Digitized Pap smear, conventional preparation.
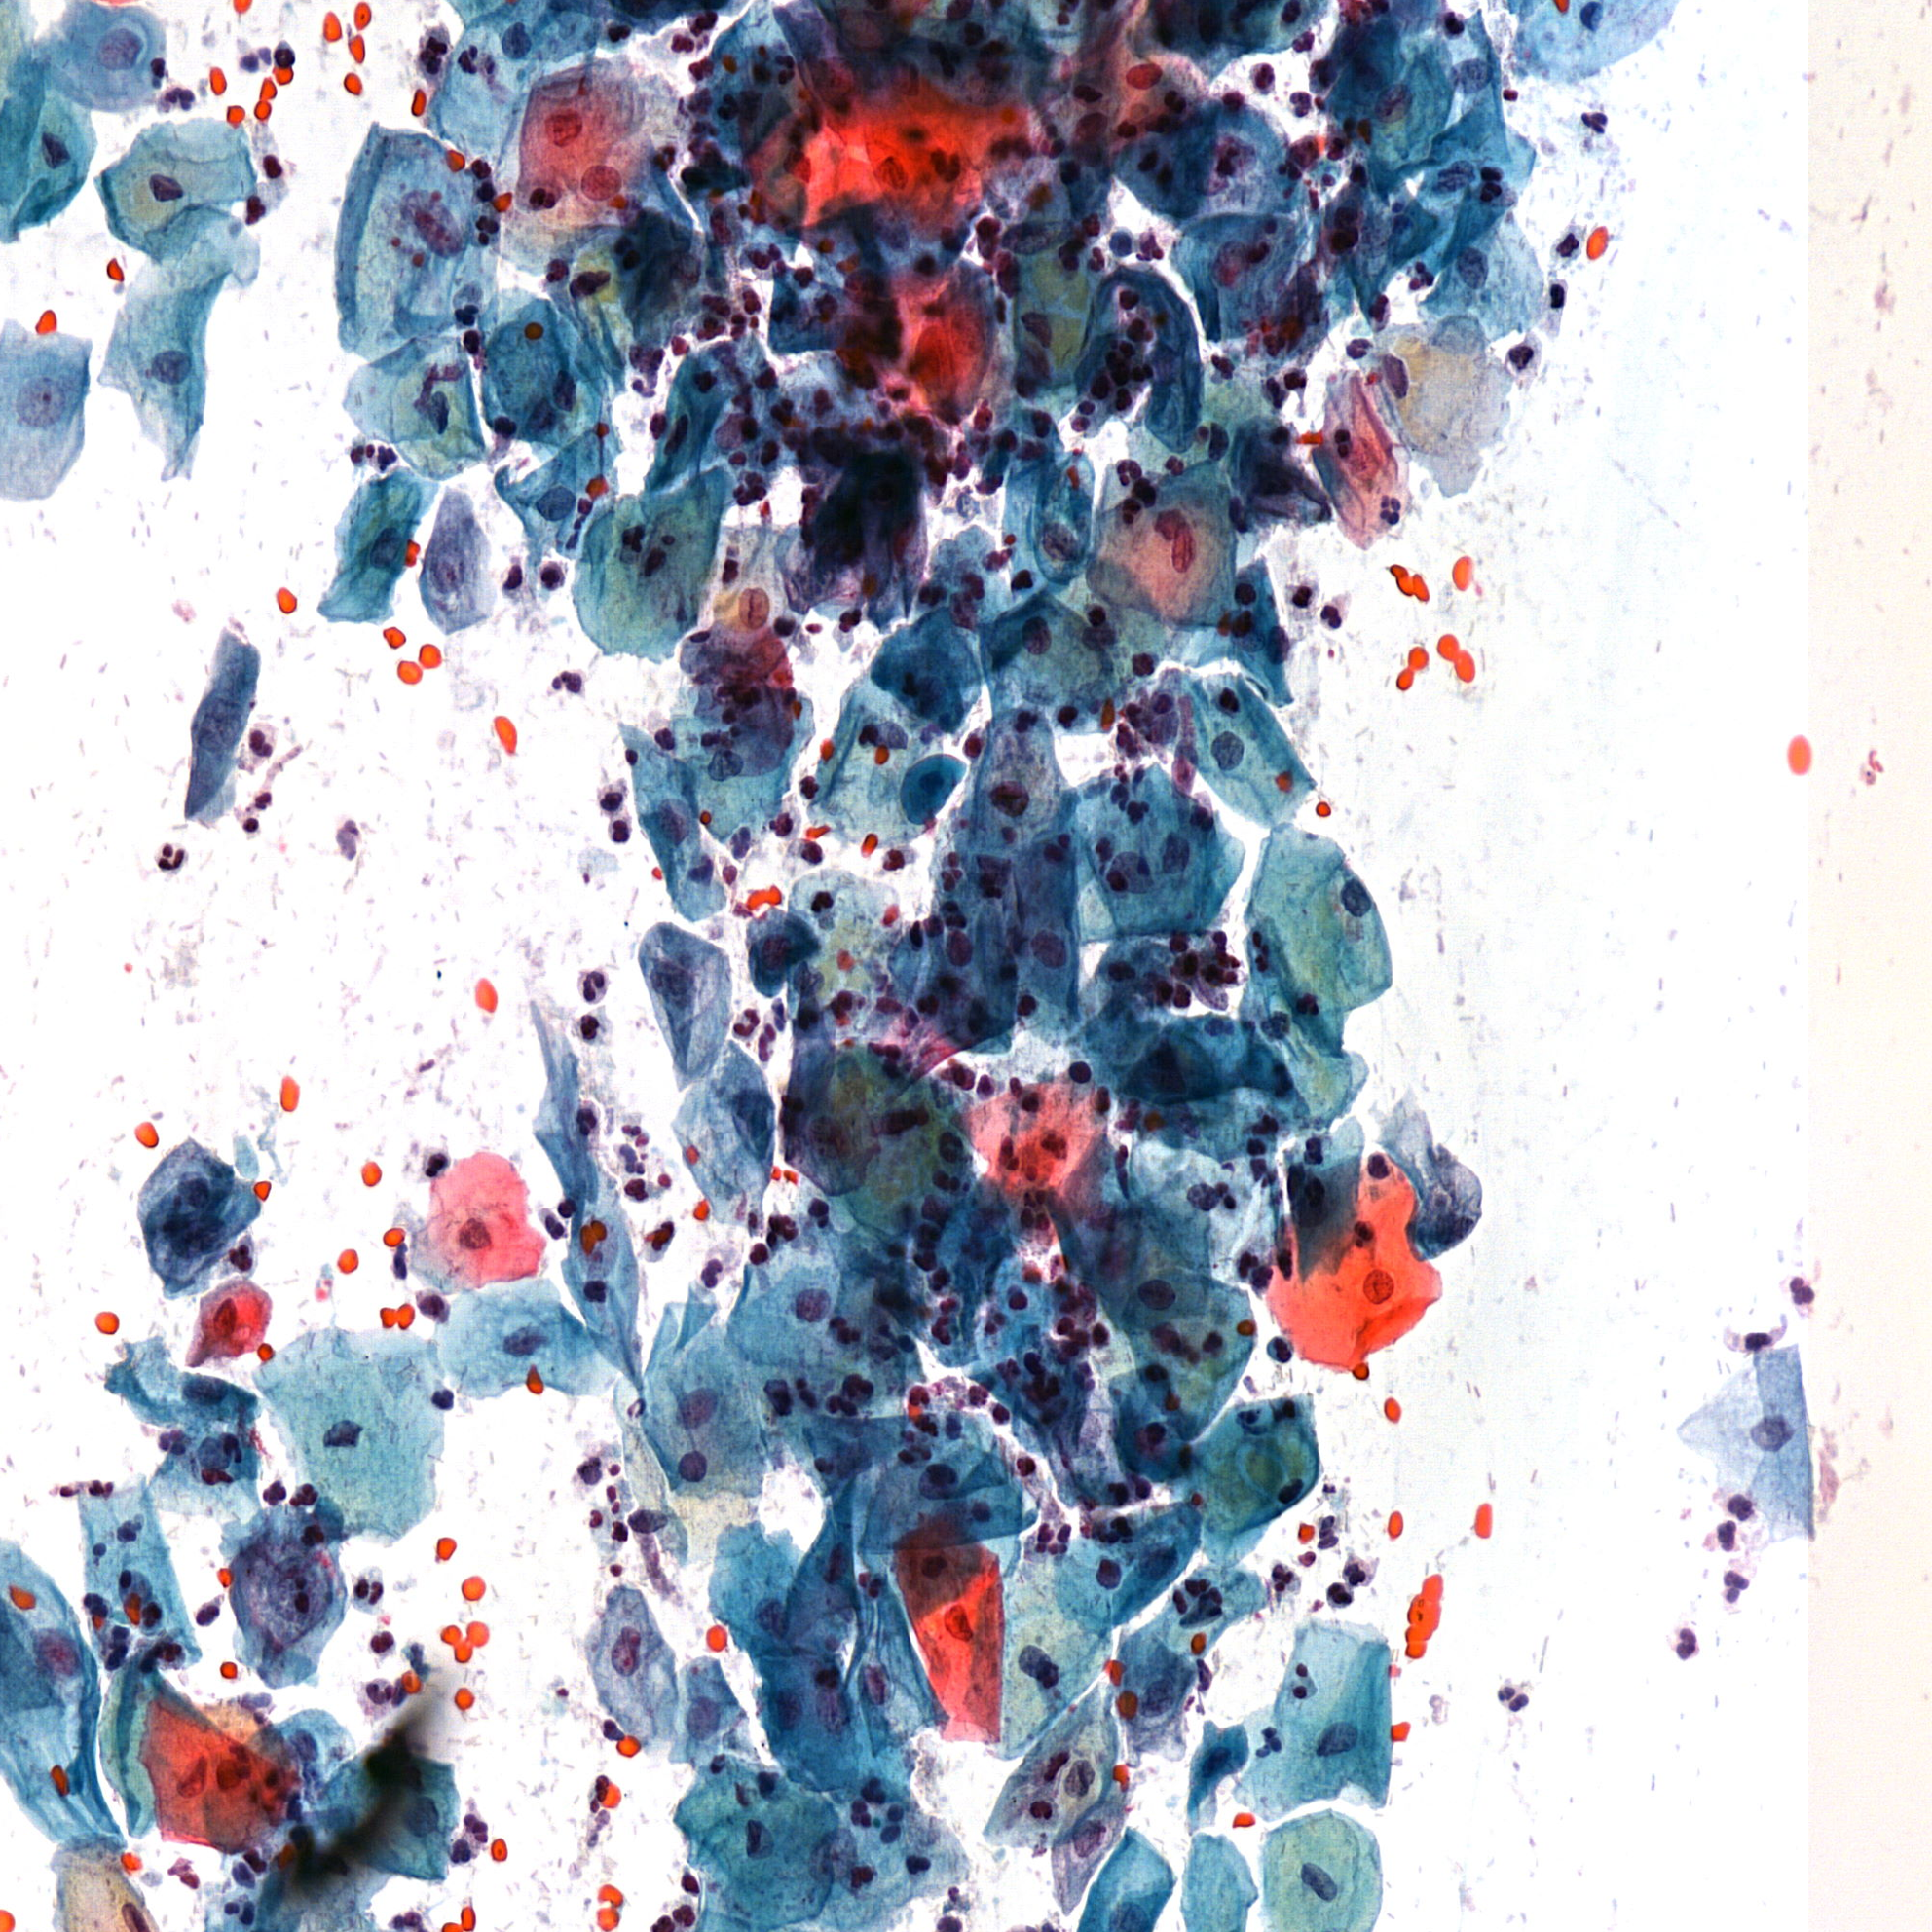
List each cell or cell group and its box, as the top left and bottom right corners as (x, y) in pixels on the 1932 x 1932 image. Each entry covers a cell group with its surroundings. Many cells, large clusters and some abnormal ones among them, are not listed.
Abnormal epithelial cells at (1414, 0), (1768, 172)
Abnormal epithelial cells at (242, 380), (518, 709)
Abnormal epithelial cells at (1069, 597), (1401, 910)
Abnormal epithelial cells at (542, 551), (895, 998)
Abnormal epithelial cells at (859, 667), (1336, 1049)
Abnormal epithelial cells at (54, 1061), (347, 1397)
Abnormal epithelial cells at (29, 1262), (258, 1482)
Abnormal epithelial cells at (1037, 1538), (1259, 1775)
Normal, NILM at (496, 1508), (818, 1834)
Abnormal epithelial cells at (917, 1678), (1149, 1930)